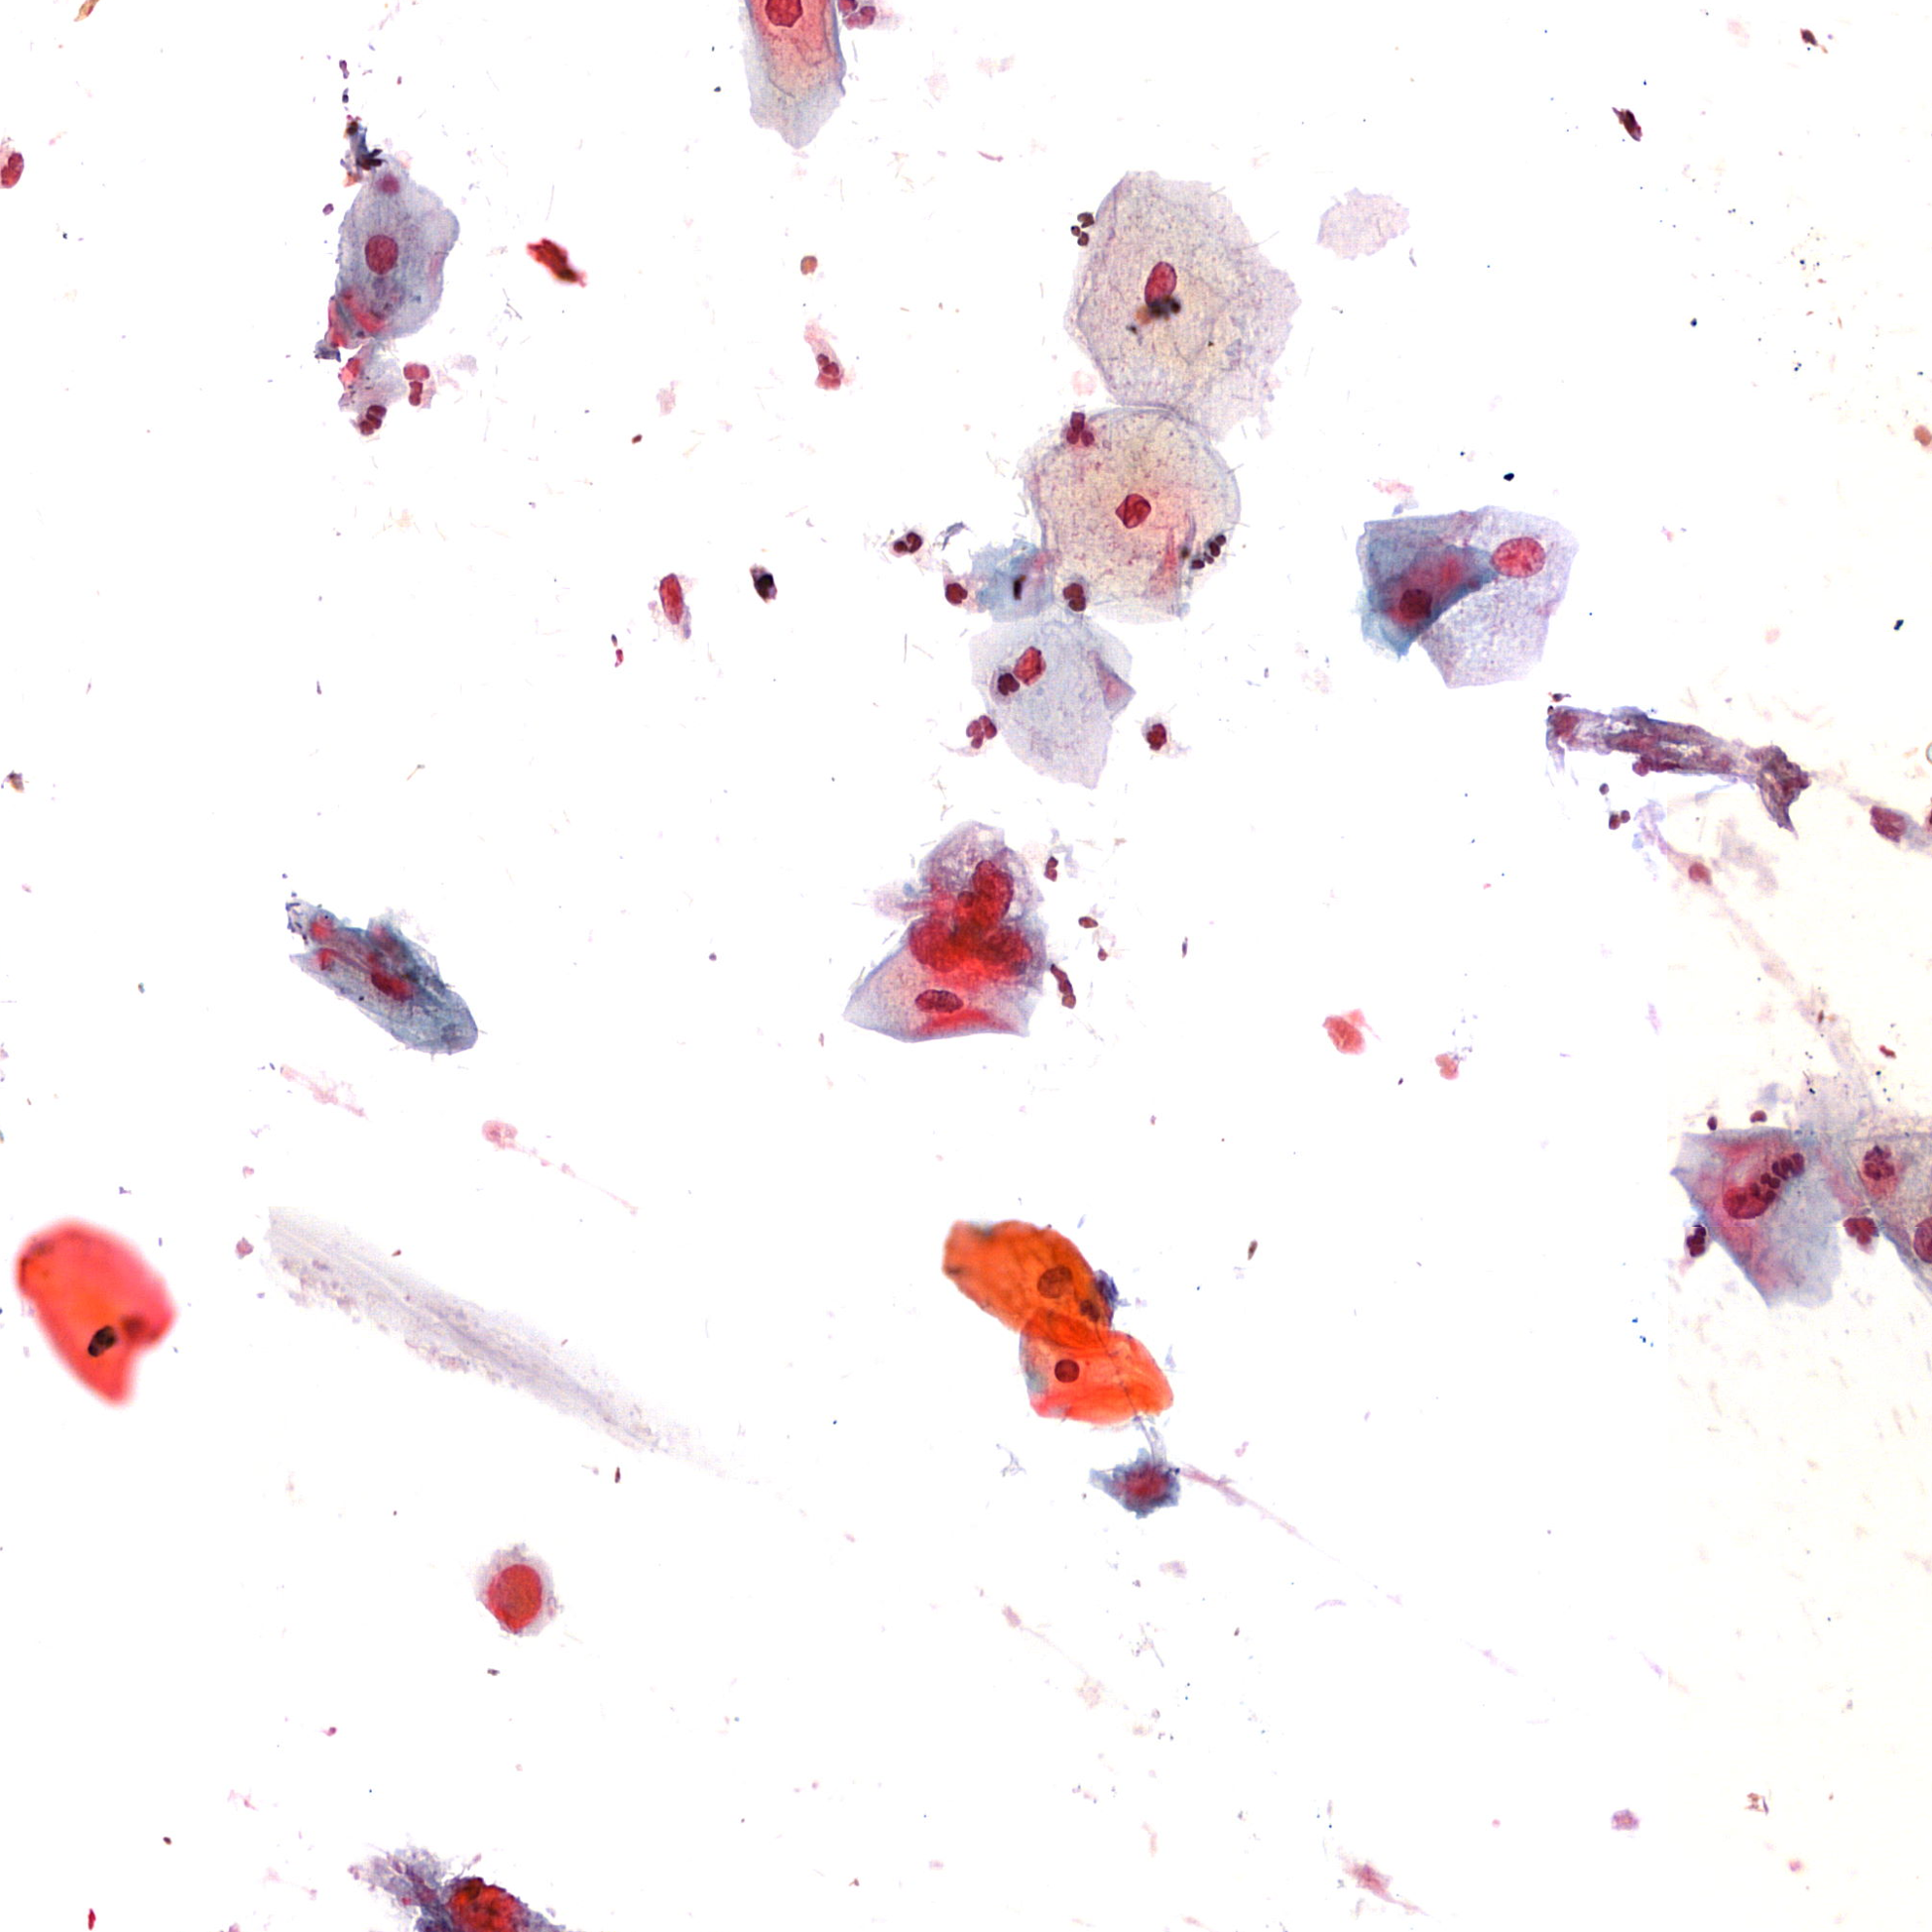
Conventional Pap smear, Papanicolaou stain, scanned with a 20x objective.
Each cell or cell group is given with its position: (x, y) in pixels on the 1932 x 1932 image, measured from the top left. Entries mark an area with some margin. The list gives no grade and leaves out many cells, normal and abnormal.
Normal cells (NILM) at (394, 259)
Normal cells (NILM) at (1185, 284)
Normal cells (NILM) at (1458, 594)
Abnormal cells (epithelial cell abnormality) at (950, 945)
Normal cells (NILM) at (390, 984)